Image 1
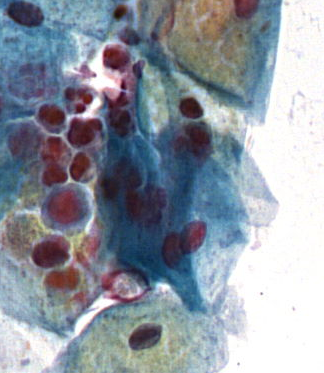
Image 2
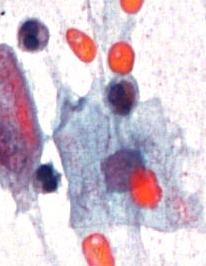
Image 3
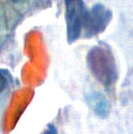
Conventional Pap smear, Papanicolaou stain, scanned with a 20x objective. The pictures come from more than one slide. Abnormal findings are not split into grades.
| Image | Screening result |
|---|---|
| 1 | negative for intraepithelial lesion or malignancy (NILM) |
| 2 | epithelial cell abnormality |
| 3 | unsuitable for assessment |